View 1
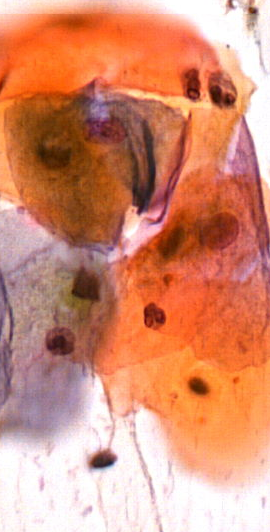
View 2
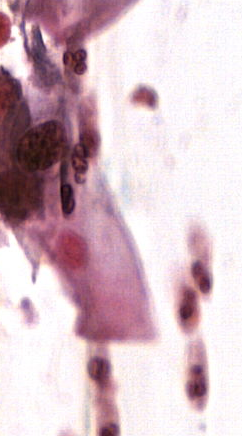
Cervical cytology (conventional smear), Papanicolaou stain.
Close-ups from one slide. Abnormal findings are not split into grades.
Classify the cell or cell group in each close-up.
View 1: normal, NILM
View 2: normal, NILM